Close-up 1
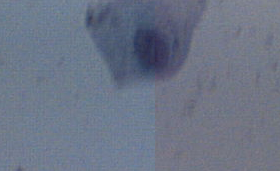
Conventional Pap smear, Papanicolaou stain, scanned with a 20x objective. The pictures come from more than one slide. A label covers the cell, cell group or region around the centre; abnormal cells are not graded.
Classified as negative for intraepithelial lesion or malignancy (NILM).
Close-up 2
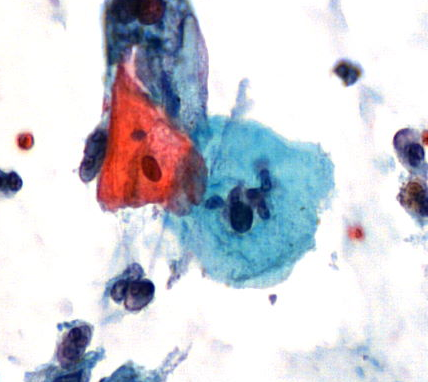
Negative for intraepithelial lesion or malignancy (NILM).
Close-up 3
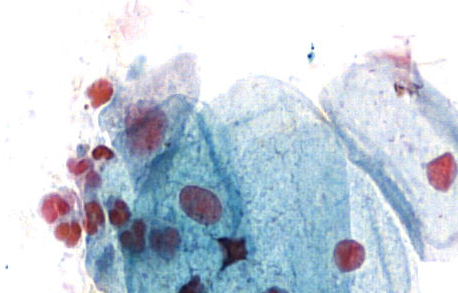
Interpretation: epithelial cell abnormality.
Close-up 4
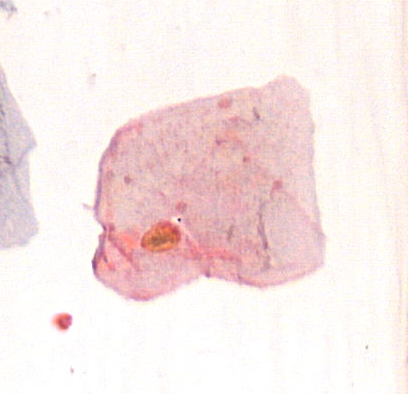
Classified as negative for intraepithelial lesion or malignancy (NILM).
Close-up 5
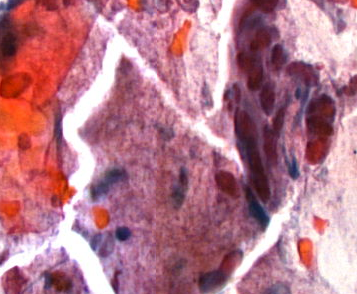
Not suitable for evaluation.